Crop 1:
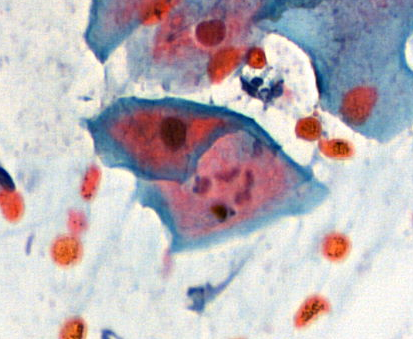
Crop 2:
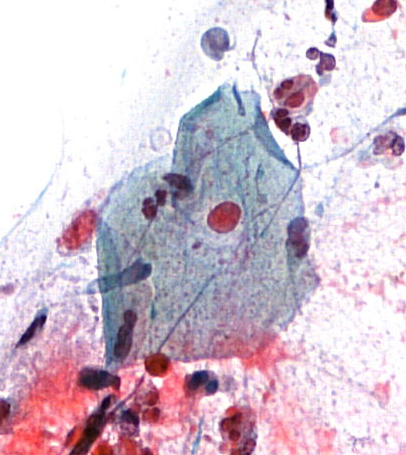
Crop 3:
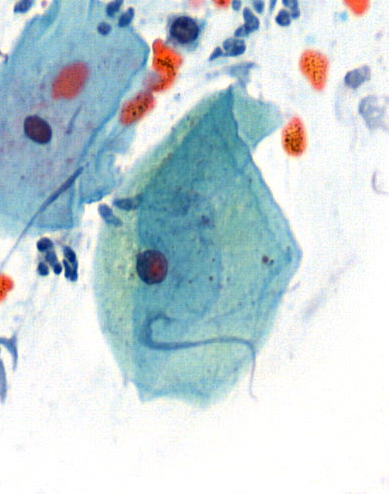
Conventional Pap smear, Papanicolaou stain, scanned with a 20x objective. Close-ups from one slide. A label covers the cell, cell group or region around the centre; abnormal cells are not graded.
Crop 1: negative for intraepithelial lesion or malignancy (NILM)
Crop 2: negative for intraepithelial lesion or malignancy (NILM)
Crop 3: negative for intraepithelial lesion or malignancy (NILM)